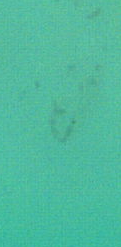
Papanicolaou-stained cervical smear.
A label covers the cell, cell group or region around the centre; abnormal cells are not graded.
{"screening_result": "not interpretable"}